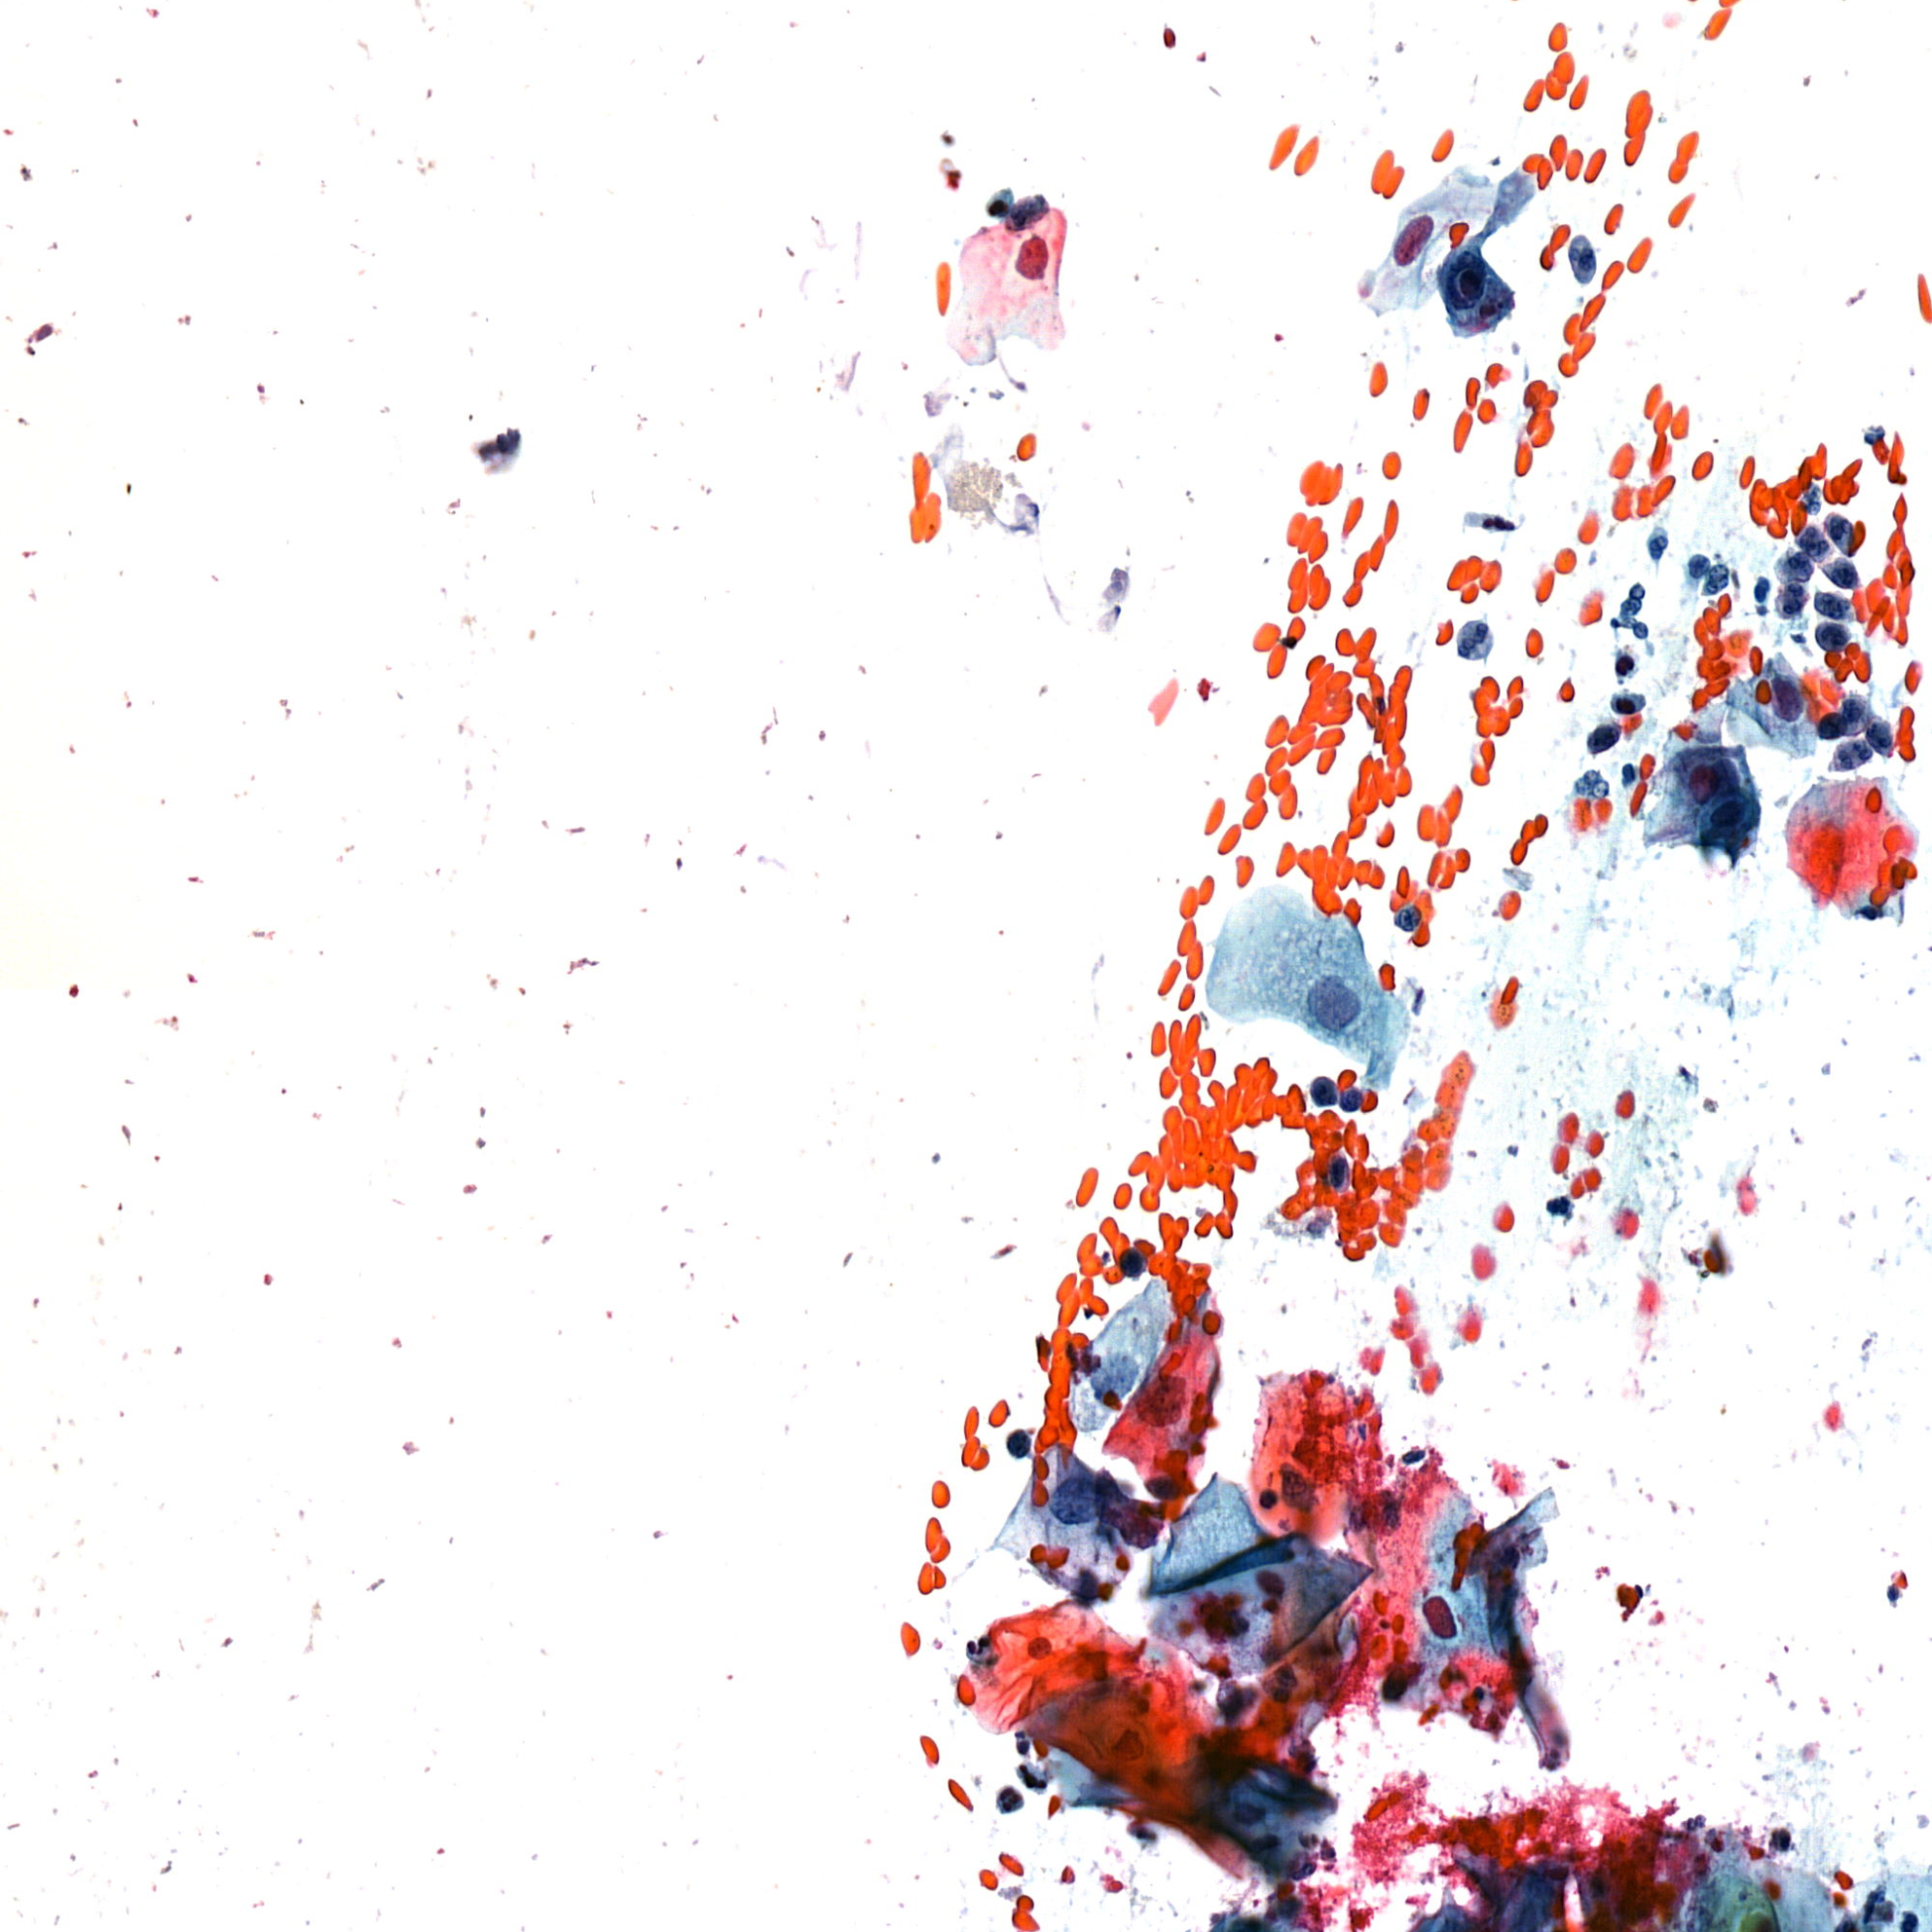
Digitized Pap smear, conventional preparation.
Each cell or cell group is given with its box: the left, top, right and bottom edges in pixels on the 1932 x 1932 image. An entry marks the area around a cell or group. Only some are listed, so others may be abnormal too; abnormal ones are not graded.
1. Abnormal epithelial cells: left=924, top=108, right=1166, bottom=402
2. Abnormal epithelial cells: left=1569, top=647, right=1858, bottom=940
3. Abnormal epithelial cells: left=1125, top=813, right=1485, bottom=1145
4. Abnormal epithelial cells: left=1002, top=1144, right=1322, bottom=1580